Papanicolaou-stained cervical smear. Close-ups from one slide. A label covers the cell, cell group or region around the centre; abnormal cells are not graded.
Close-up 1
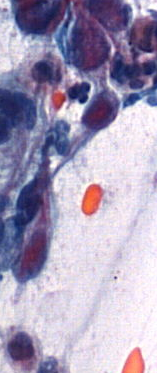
Interpretation: epithelial cell abnormality.
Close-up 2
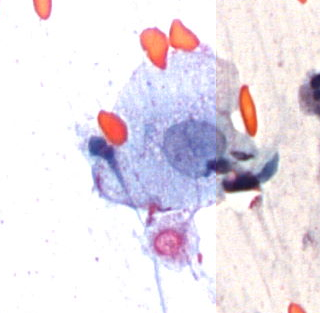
Read as epithelial cell abnormality.
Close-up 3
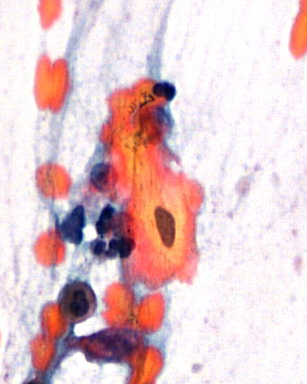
Classified as epithelial cell abnormality.
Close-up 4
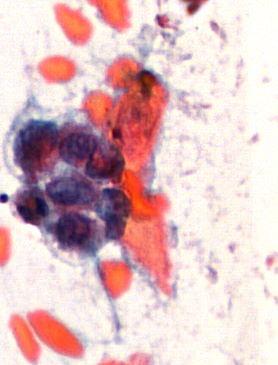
Seen here: epithelial cell abnormality.
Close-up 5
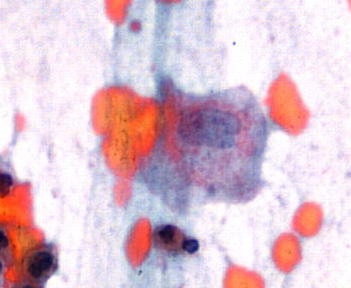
Classified as epithelial cell abnormality.
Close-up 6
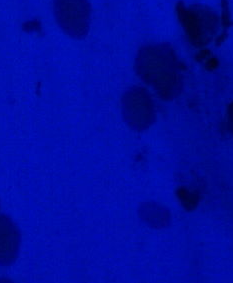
Seen here: unsuitable for assessment.
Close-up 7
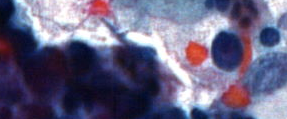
Epithelial cell abnormality.
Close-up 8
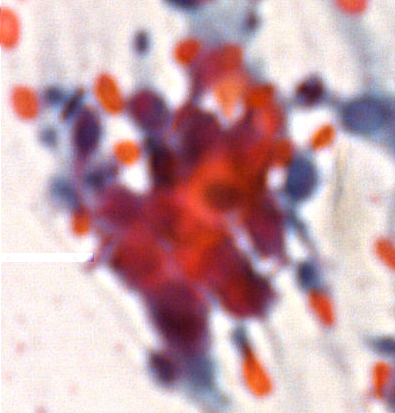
Epithelial cell abnormality.